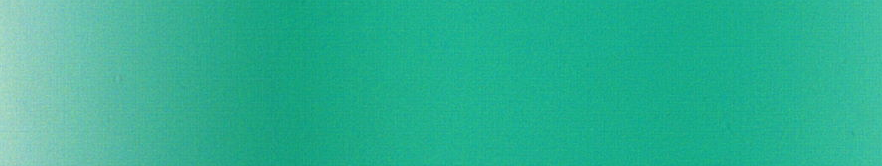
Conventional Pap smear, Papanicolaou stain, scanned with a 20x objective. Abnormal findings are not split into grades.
{"screening_result": "not interpretable"}